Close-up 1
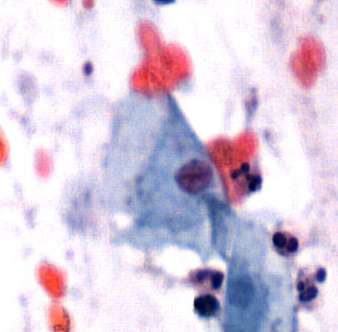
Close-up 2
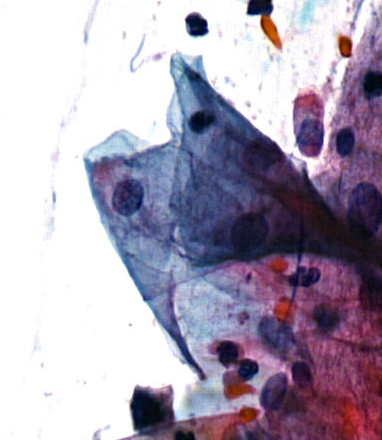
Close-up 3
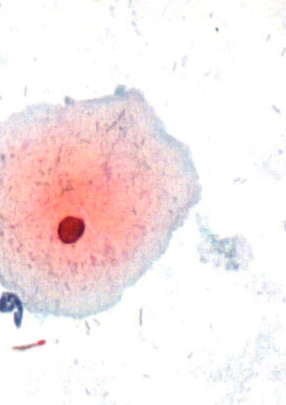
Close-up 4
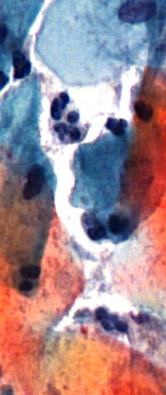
Cervical cytology (conventional smear), Papanicolaou stain.
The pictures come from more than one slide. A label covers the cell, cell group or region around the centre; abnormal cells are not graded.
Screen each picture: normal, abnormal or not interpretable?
Close-up 1: normal cells (NILM)
Close-up 2: normal cells (NILM)
Close-up 3: normal cells (NILM)
Close-up 4: not suitable for evaluation